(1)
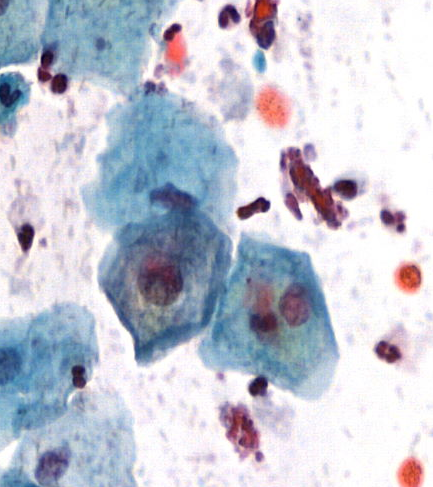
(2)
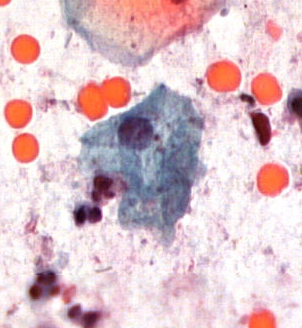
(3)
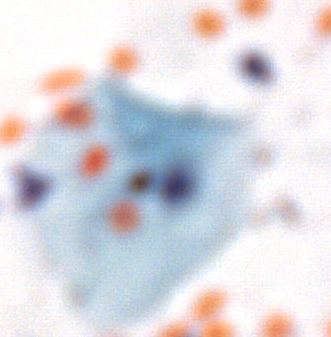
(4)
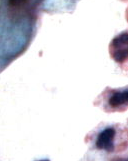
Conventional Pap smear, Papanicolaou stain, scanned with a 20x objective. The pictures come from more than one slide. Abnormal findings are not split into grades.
Image 1: epithelial cell abnormality
Image 2: no epithelial abnormality (NILM)
Image 3: unsuitable for assessment
Image 4: unsuitable for assessment